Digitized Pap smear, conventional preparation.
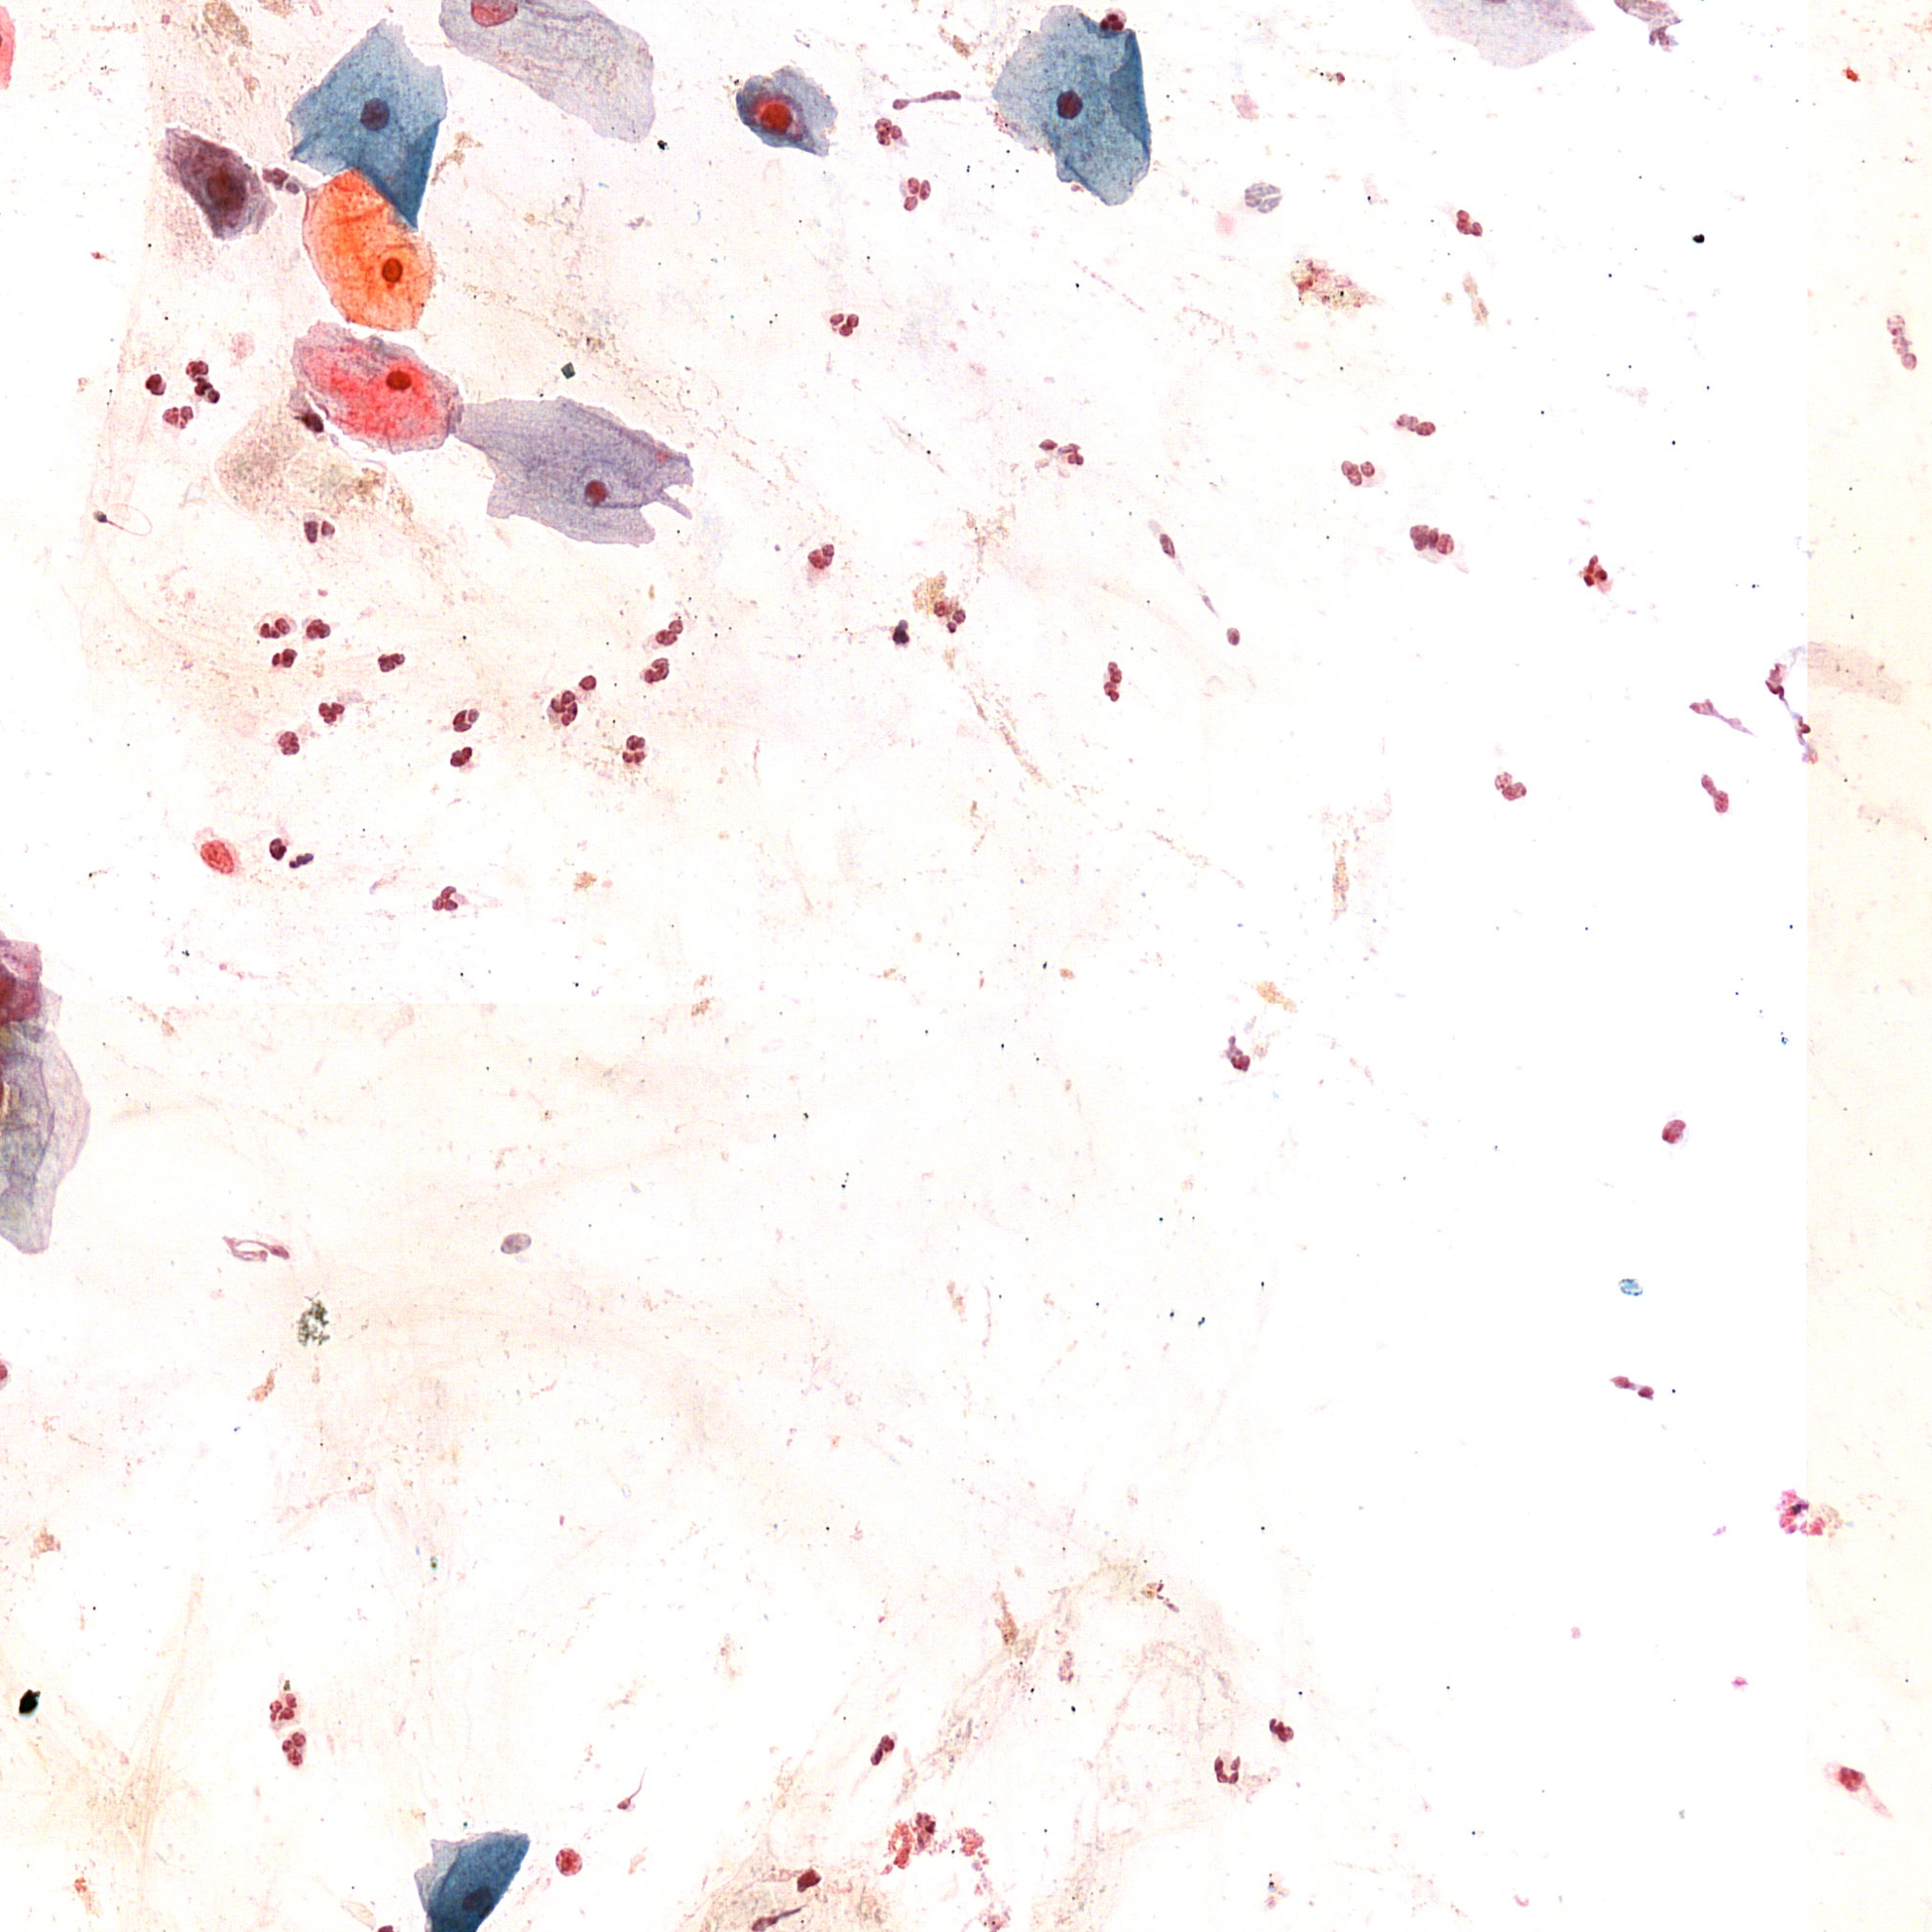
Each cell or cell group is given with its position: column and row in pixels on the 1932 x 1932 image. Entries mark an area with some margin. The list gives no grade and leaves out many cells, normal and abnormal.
Negative for intraepithelial lesion or malignancy (NILM): column 1086, row 118; column 367, row 198; column 587, row 469